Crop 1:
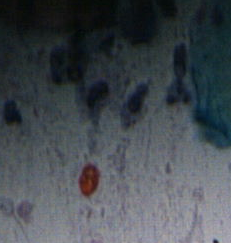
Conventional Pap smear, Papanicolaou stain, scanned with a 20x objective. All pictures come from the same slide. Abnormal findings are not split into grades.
Read as unsuitable for assessment.
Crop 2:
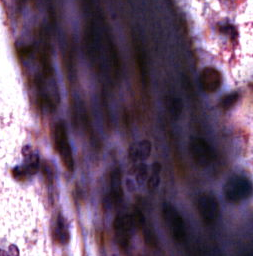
Classified as unsuitable for assessment.
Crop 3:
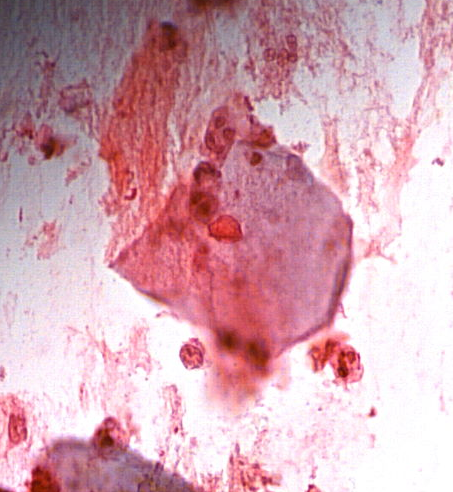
Classified as normal cells (NILM).
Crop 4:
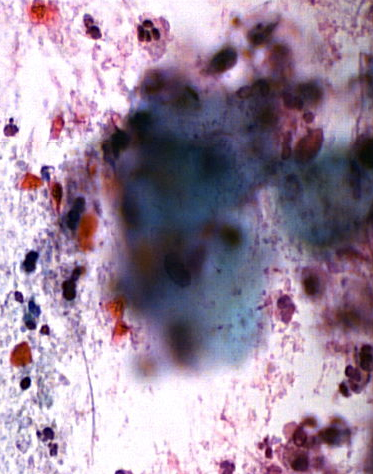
Read as unsuitable for assessment.
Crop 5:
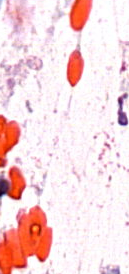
Seen here: unsuitable for assessment.